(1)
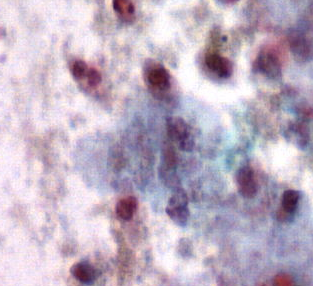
Papanicolaou-stained cervical smear.
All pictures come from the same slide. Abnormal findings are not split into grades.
Interpretation: not suitable for evaluation.
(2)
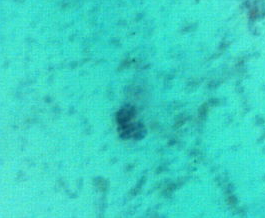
Seen here: not suitable for evaluation.
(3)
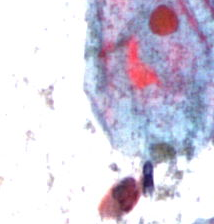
Read as not suitable for evaluation.
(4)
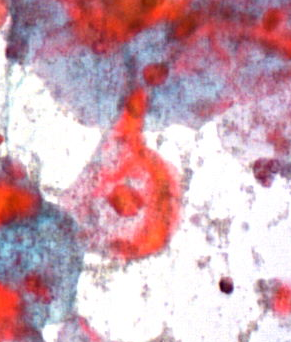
Seen here: normal cells (NILM).